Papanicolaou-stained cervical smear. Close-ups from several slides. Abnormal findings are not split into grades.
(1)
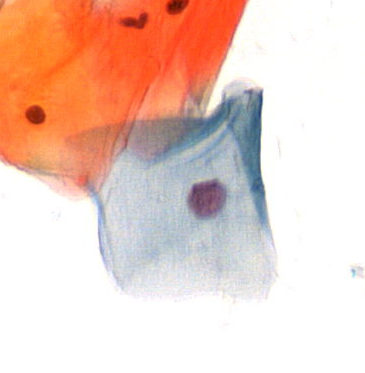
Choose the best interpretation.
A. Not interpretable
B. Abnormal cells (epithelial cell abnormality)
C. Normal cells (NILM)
C. Normal cells (NILM)
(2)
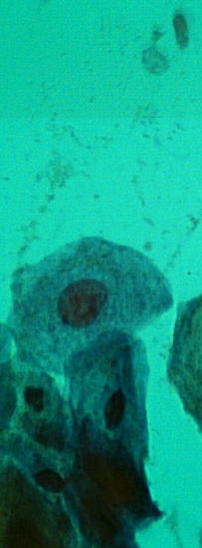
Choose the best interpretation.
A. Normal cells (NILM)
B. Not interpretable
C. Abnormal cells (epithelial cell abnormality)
C. Abnormal cells (epithelial cell abnormality)
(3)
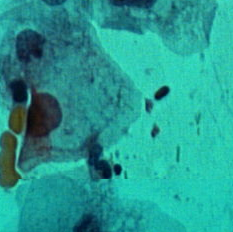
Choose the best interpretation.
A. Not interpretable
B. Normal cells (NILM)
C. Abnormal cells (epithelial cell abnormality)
C. Abnormal cells (epithelial cell abnormality)